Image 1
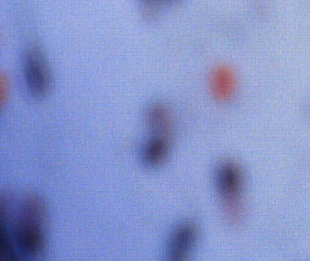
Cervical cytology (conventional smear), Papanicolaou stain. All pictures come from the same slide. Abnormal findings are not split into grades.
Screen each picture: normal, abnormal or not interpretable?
Not suitable for evaluation.
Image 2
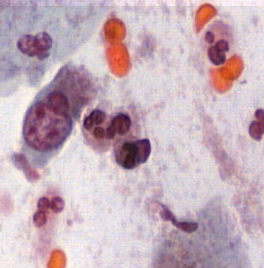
Not suitable for evaluation.
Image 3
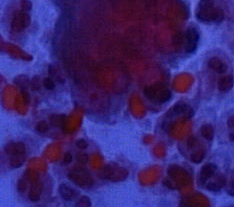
Classified as not suitable for evaluation.
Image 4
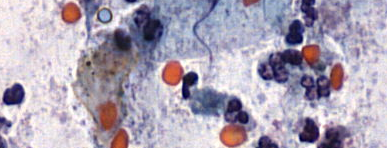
Not suitable for evaluation.
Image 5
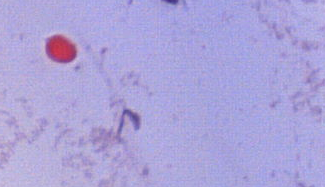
Classified as not suitable for evaluation.